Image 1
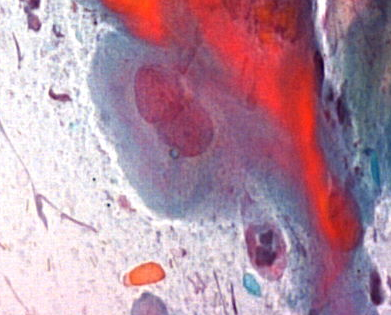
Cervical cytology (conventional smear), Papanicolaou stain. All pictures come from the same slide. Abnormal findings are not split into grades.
{"screening_result": "abnormal cells (epithelial cell abnormality)"}
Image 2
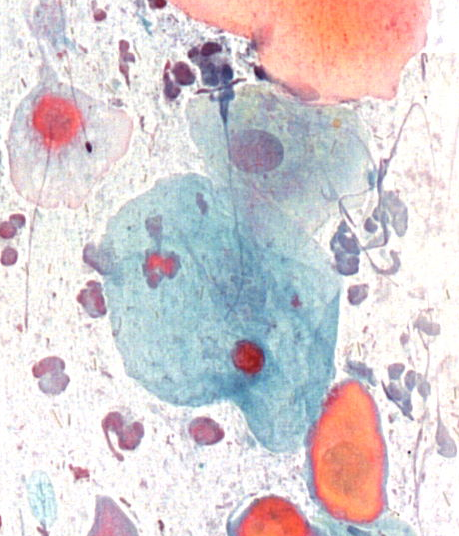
{"screening_result": "normal cells (NILM)"}
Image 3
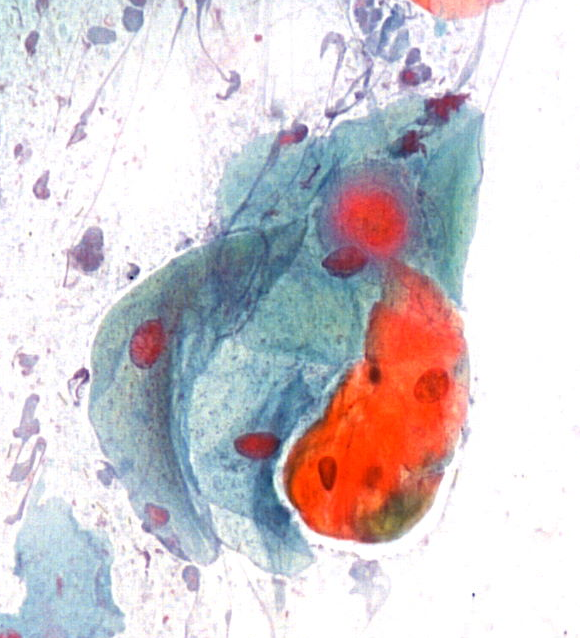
{"screening_result": "normal cells (NILM)"}
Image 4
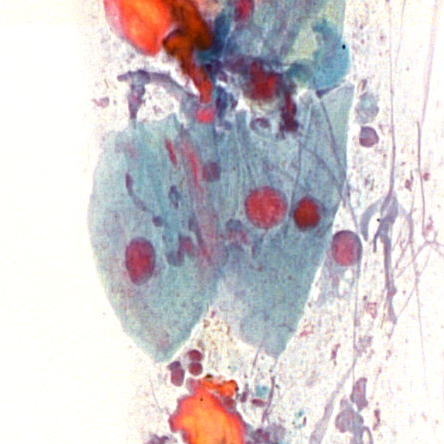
{"screening_result": "normal cells (NILM)"}
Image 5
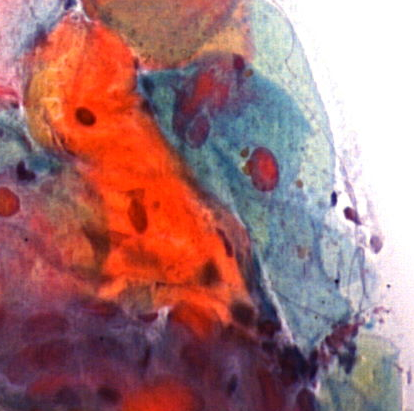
{"screening_result": "normal cells (NILM)"}